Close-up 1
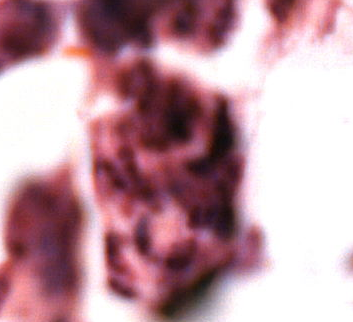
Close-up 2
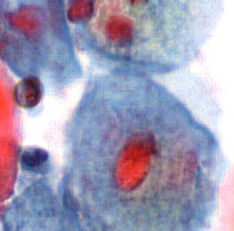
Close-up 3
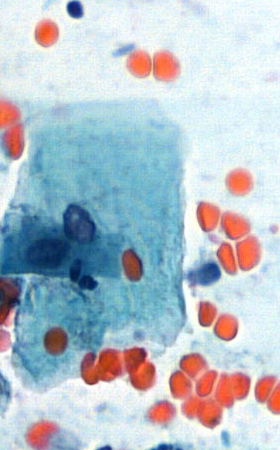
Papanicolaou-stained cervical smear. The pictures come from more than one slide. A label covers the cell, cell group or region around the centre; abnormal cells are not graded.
{"close-up_1": "not interpretable", "close-up_2": "normal cells (NILM)", "close-up_3": "normal cells (NILM)"}